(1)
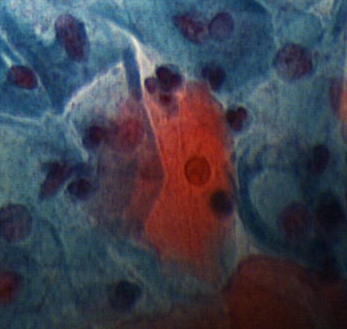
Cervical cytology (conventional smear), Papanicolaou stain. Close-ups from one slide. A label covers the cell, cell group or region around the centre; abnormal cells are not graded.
Screening result: no epithelial abnormality (NILM)
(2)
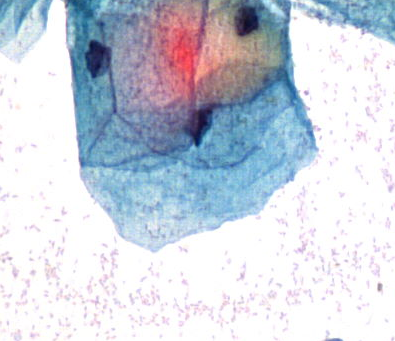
Screening result: no epithelial abnormality (NILM)